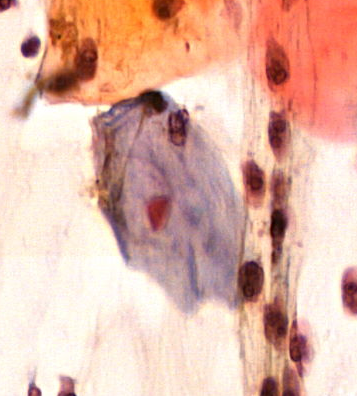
Digitized Pap smear, conventional preparation.
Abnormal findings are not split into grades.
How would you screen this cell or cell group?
Classified as normal, NILM.